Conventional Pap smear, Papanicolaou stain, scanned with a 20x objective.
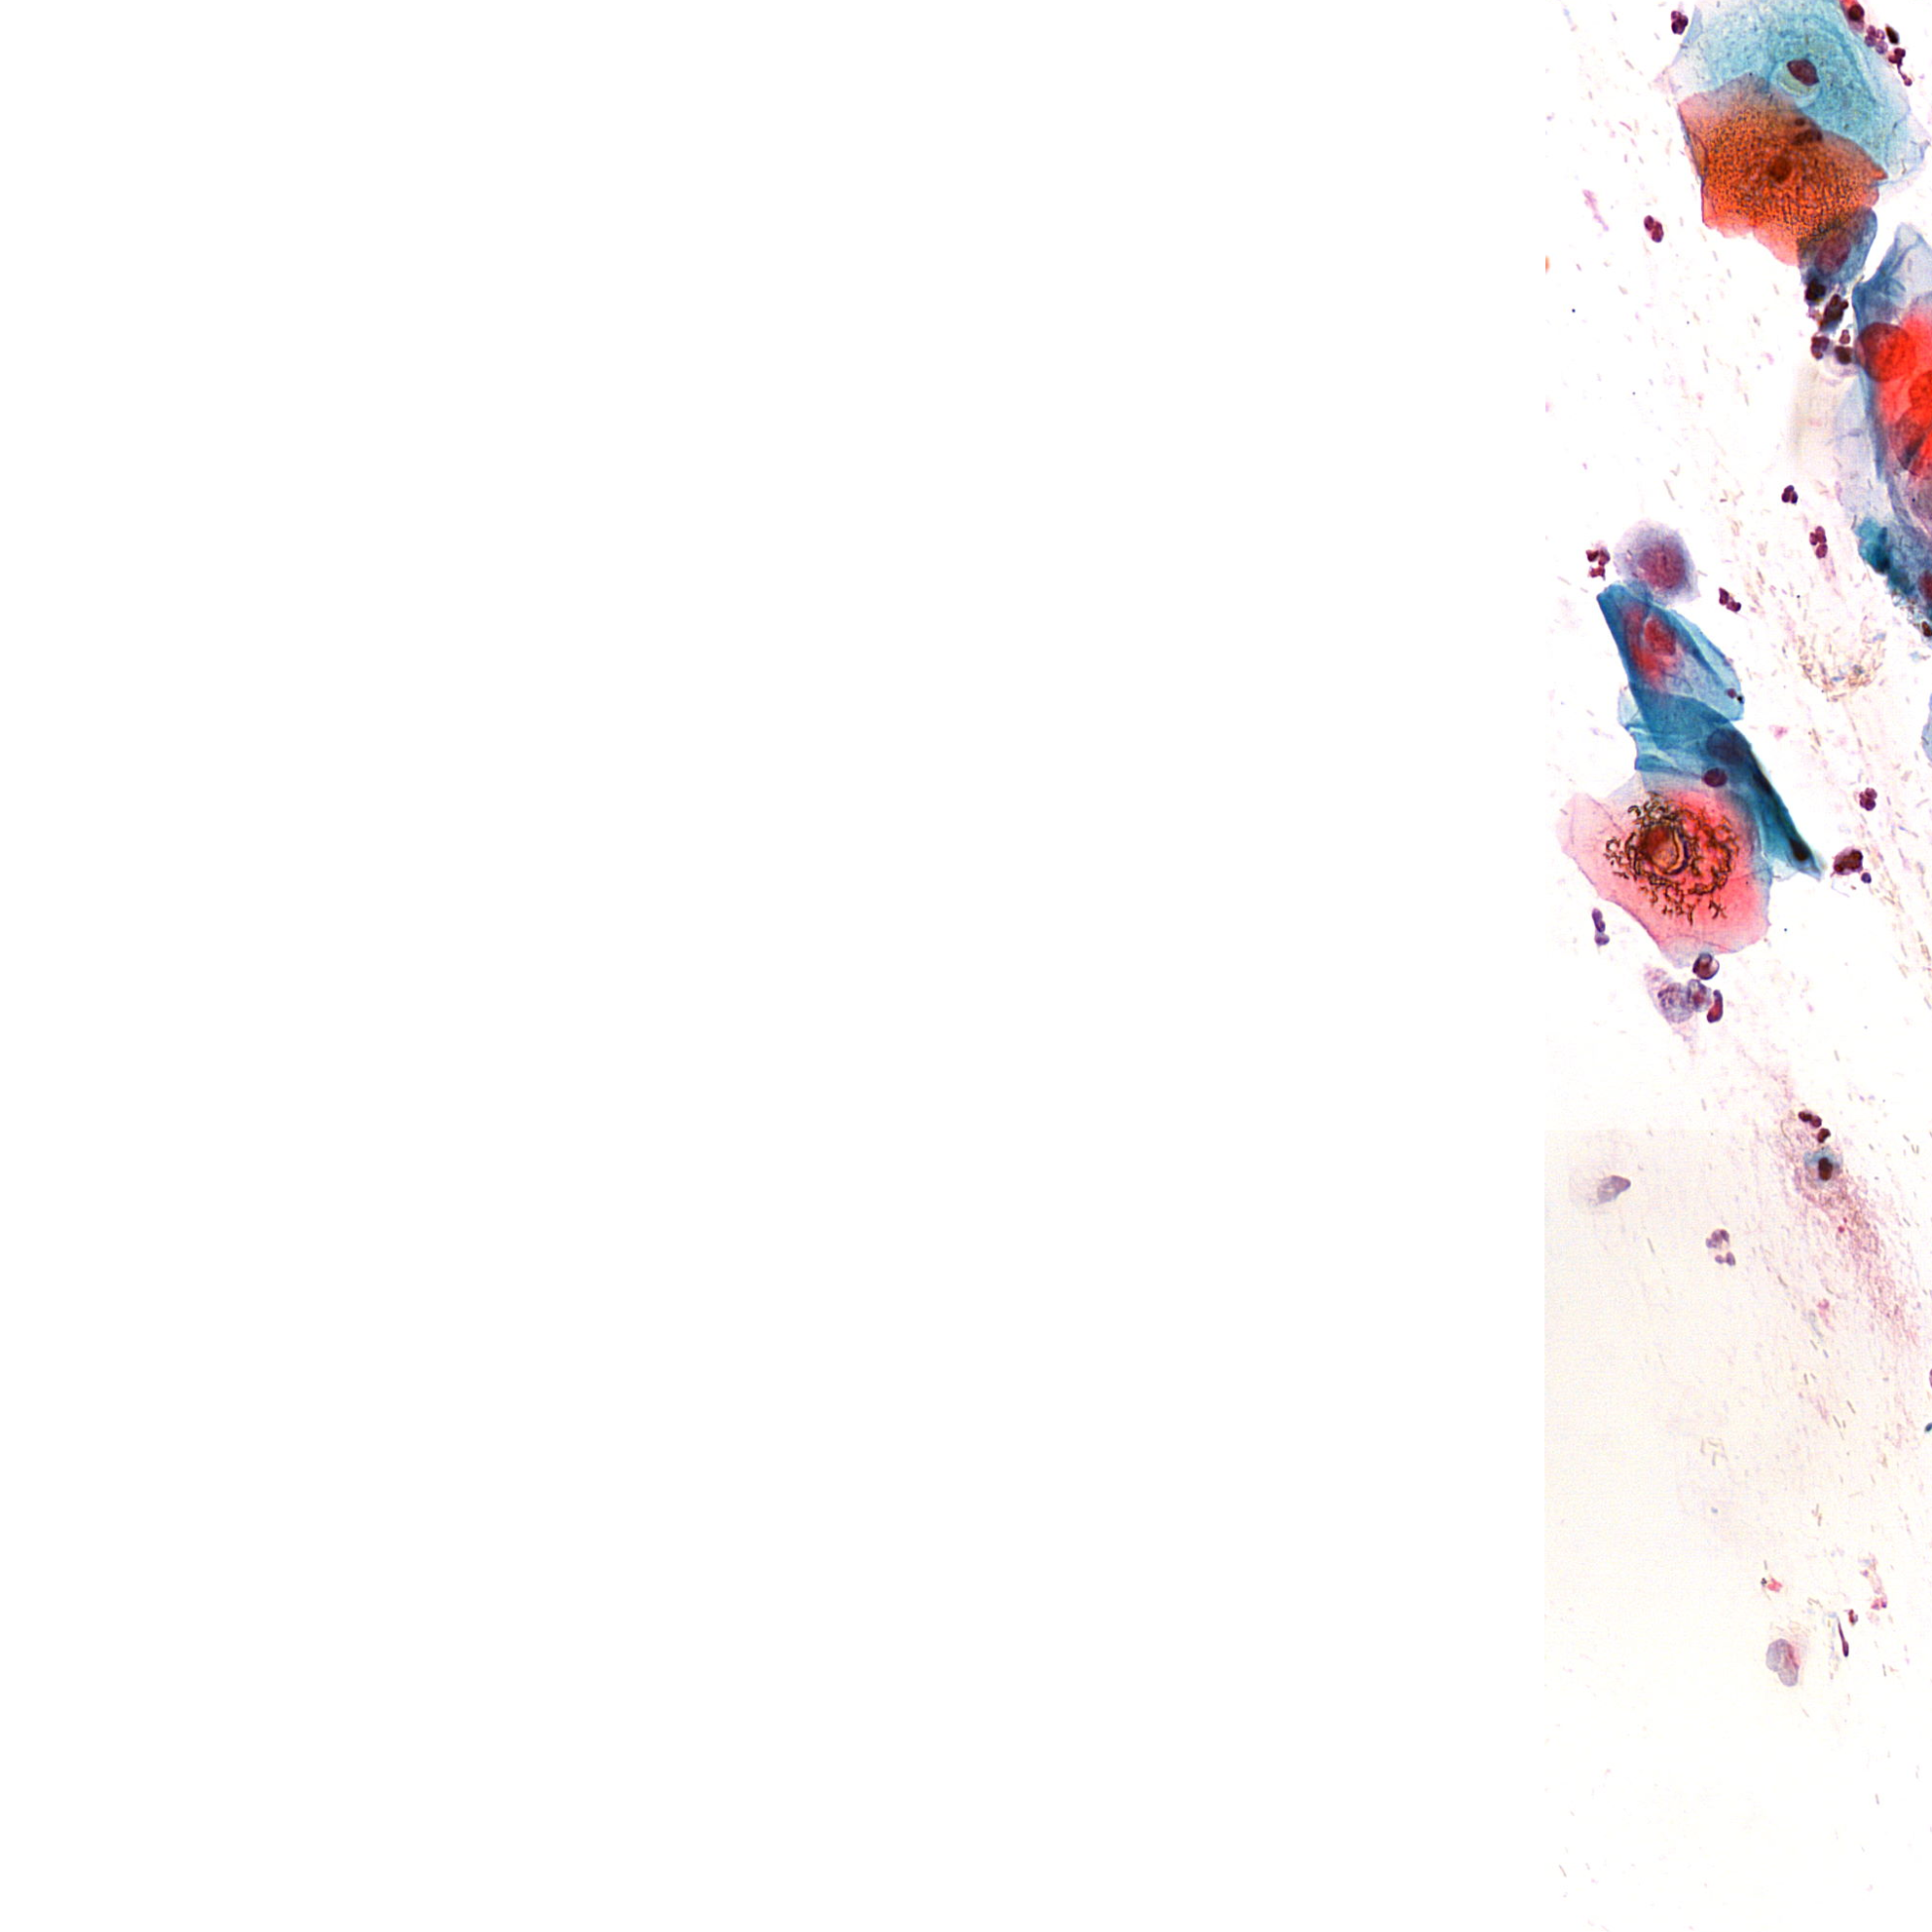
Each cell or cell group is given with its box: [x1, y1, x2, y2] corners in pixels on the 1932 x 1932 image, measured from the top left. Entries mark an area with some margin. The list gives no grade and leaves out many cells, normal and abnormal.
Normal, NILM at [1475, 565, 1861, 1053]